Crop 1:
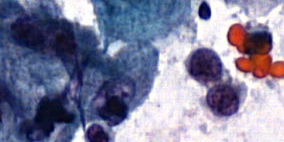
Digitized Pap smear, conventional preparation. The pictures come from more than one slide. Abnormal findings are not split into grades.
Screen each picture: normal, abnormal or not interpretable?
Classified as not suitable for evaluation.
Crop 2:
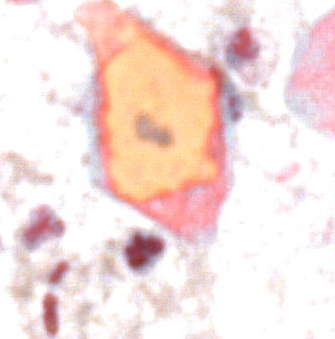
Not suitable for evaluation.
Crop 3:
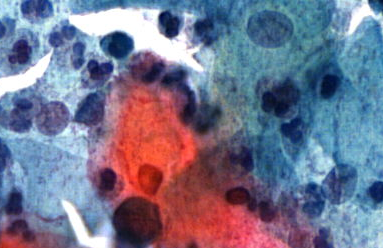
Classified as normal cells (NILM).
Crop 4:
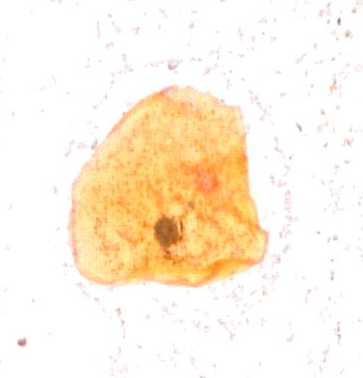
Seen here: normal cells (NILM).